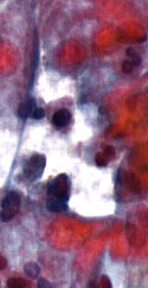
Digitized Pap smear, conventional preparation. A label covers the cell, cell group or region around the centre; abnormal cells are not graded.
{"screening_result": "not interpretable"}